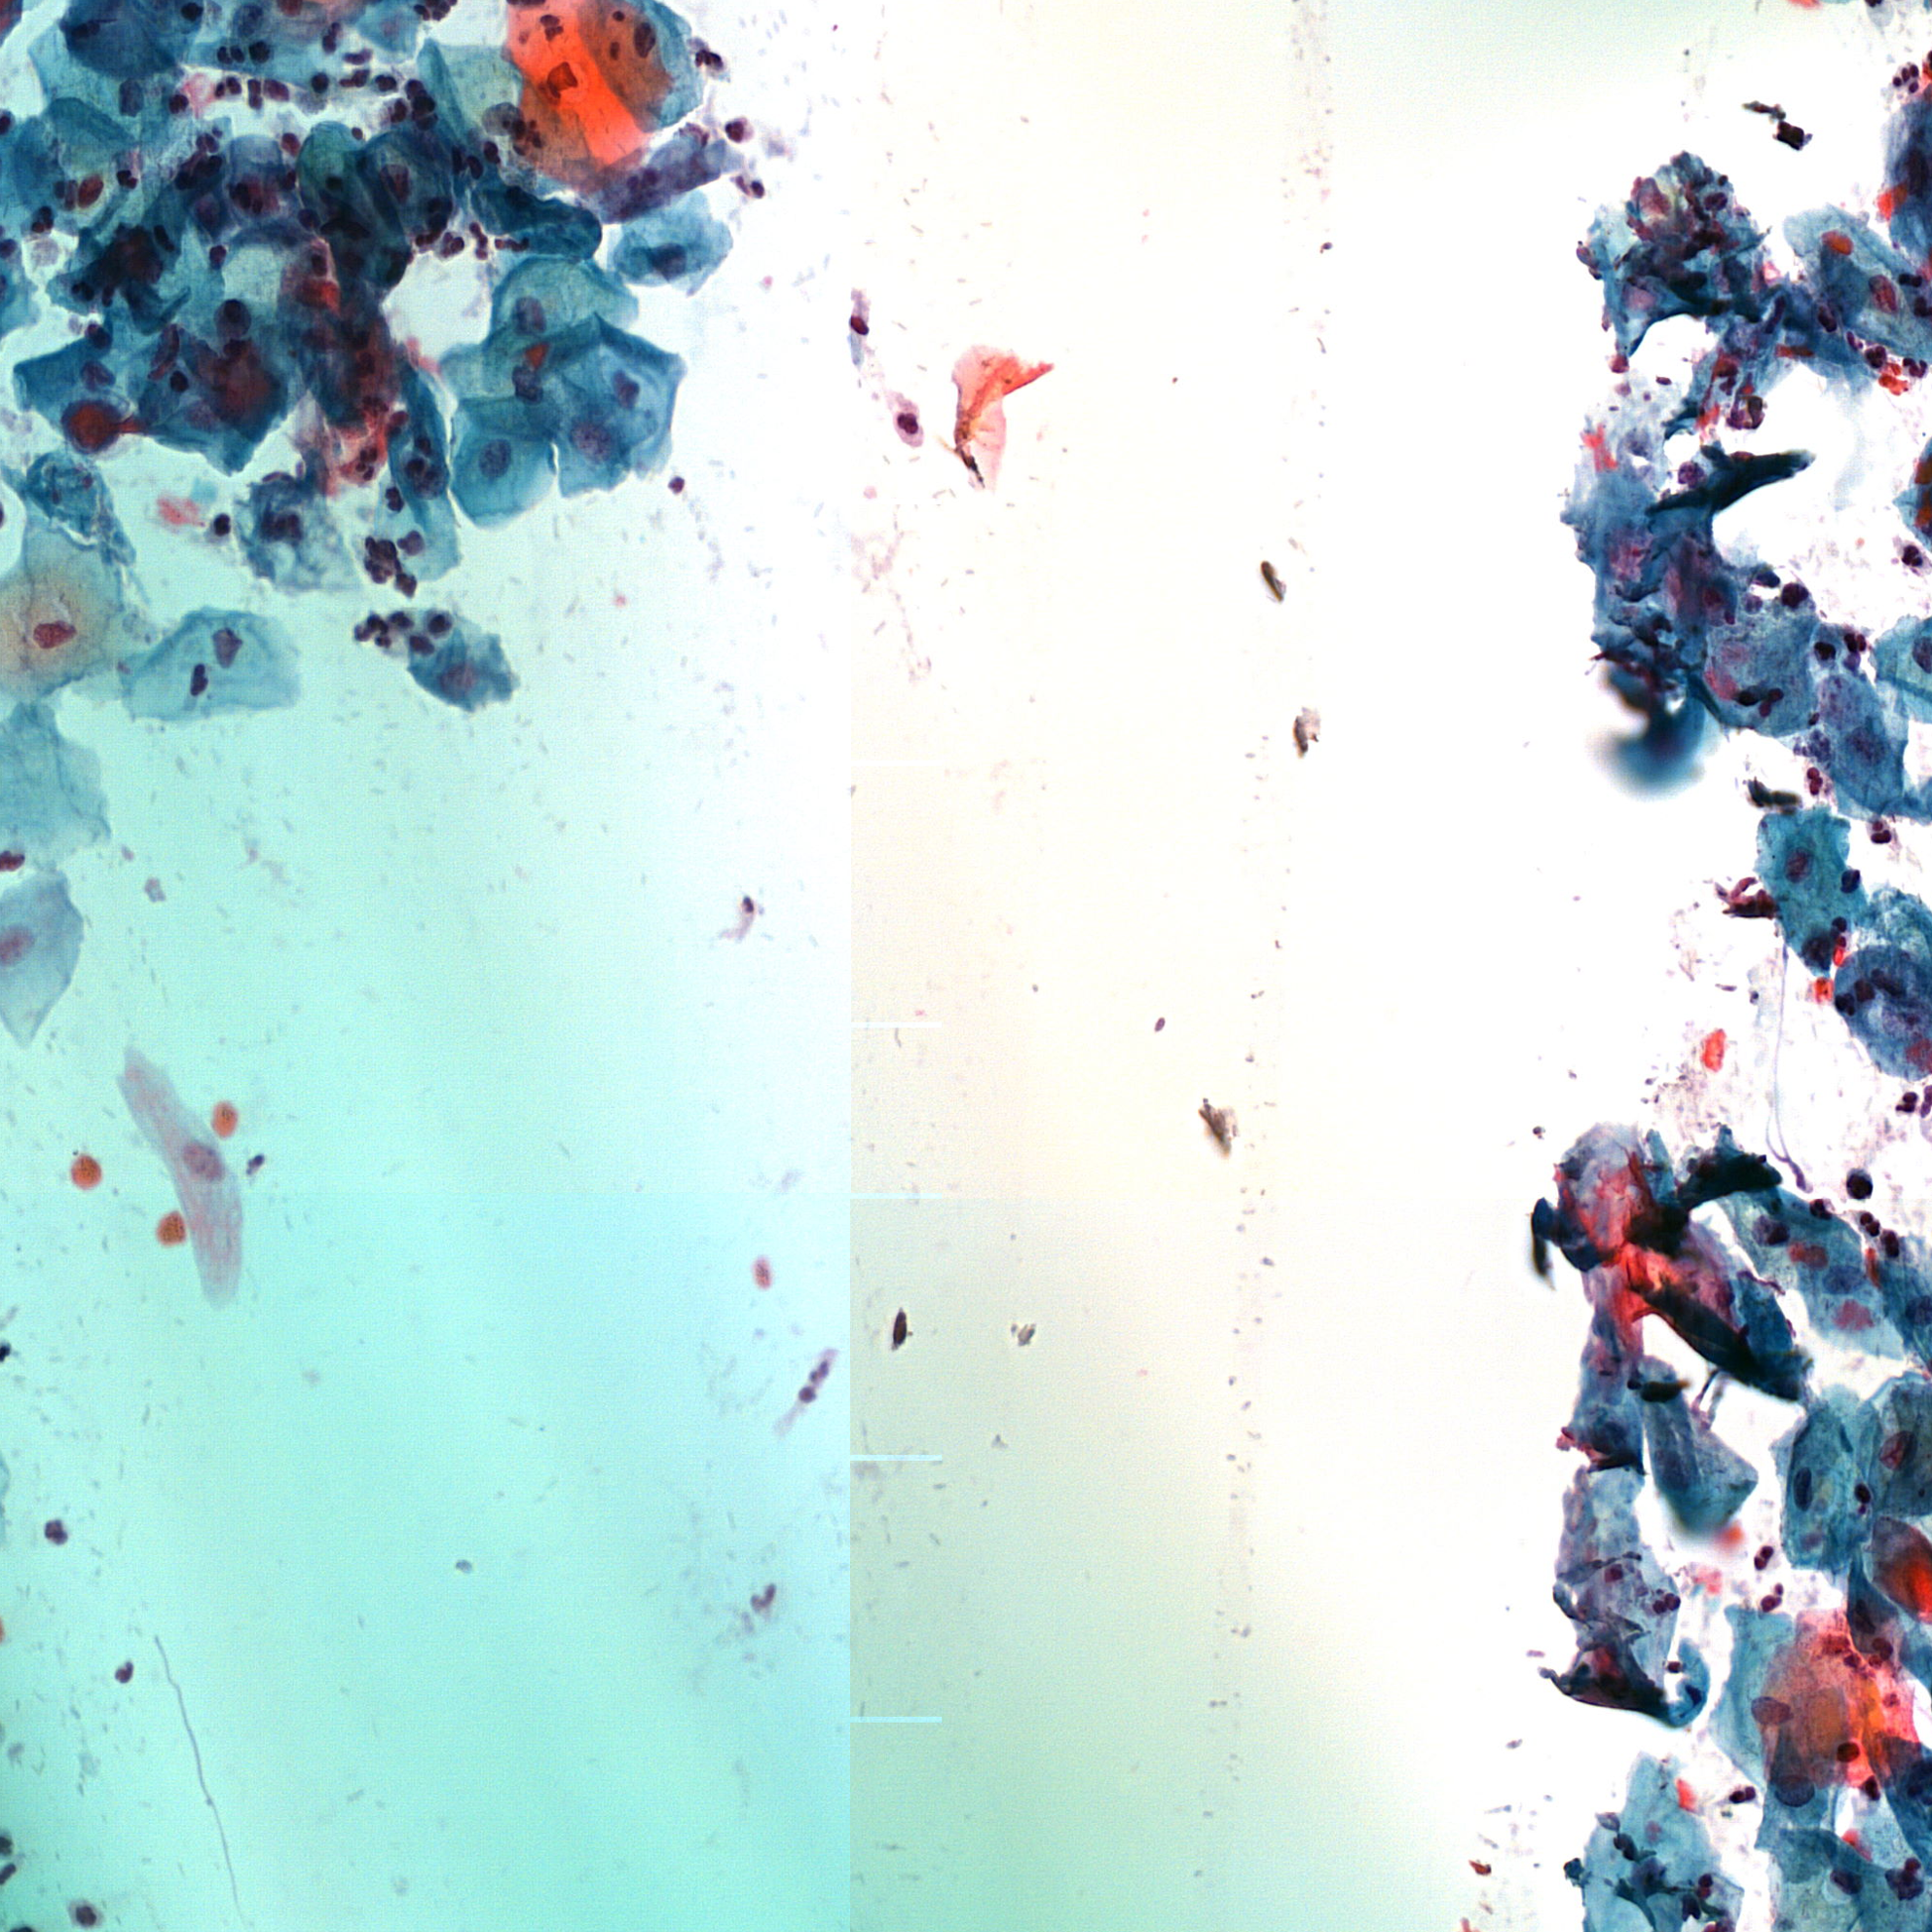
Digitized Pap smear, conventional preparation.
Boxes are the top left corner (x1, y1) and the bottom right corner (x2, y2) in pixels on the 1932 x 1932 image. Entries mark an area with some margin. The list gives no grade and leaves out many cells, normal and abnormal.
No epithelial abnormality (NILM) at x1=1500, y1=71, x2=1868, y2=420
Abnormal cells (epithelial cell abnormality) at x1=1679, y1=1124, x2=1932, y2=1437
Abnormal cells (epithelial cell abnormality) at x1=1694, y1=1299, x2=1932, y2=1681